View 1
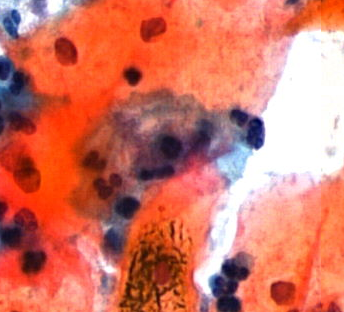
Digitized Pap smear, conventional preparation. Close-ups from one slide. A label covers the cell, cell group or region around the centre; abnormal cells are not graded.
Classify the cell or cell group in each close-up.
Read as normal cells (NILM).
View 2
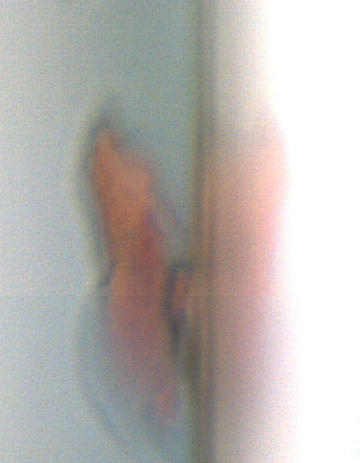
Not interpretable.
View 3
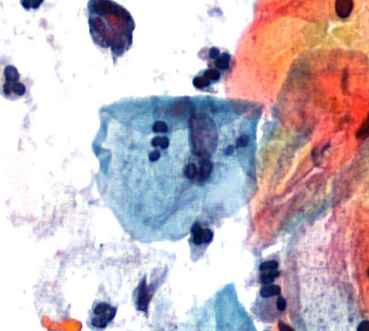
Seen here: not interpretable.
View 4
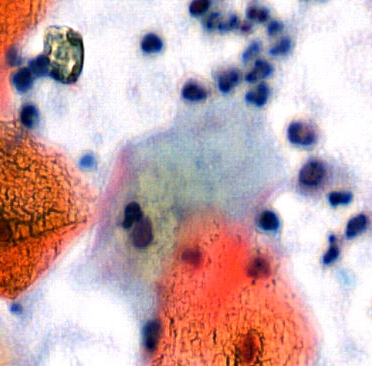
Seen here: not interpretable.
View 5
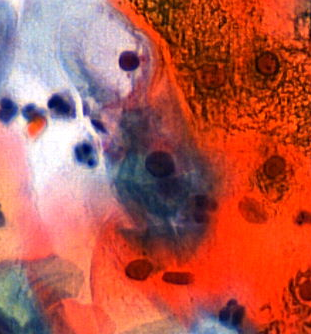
Not interpretable.